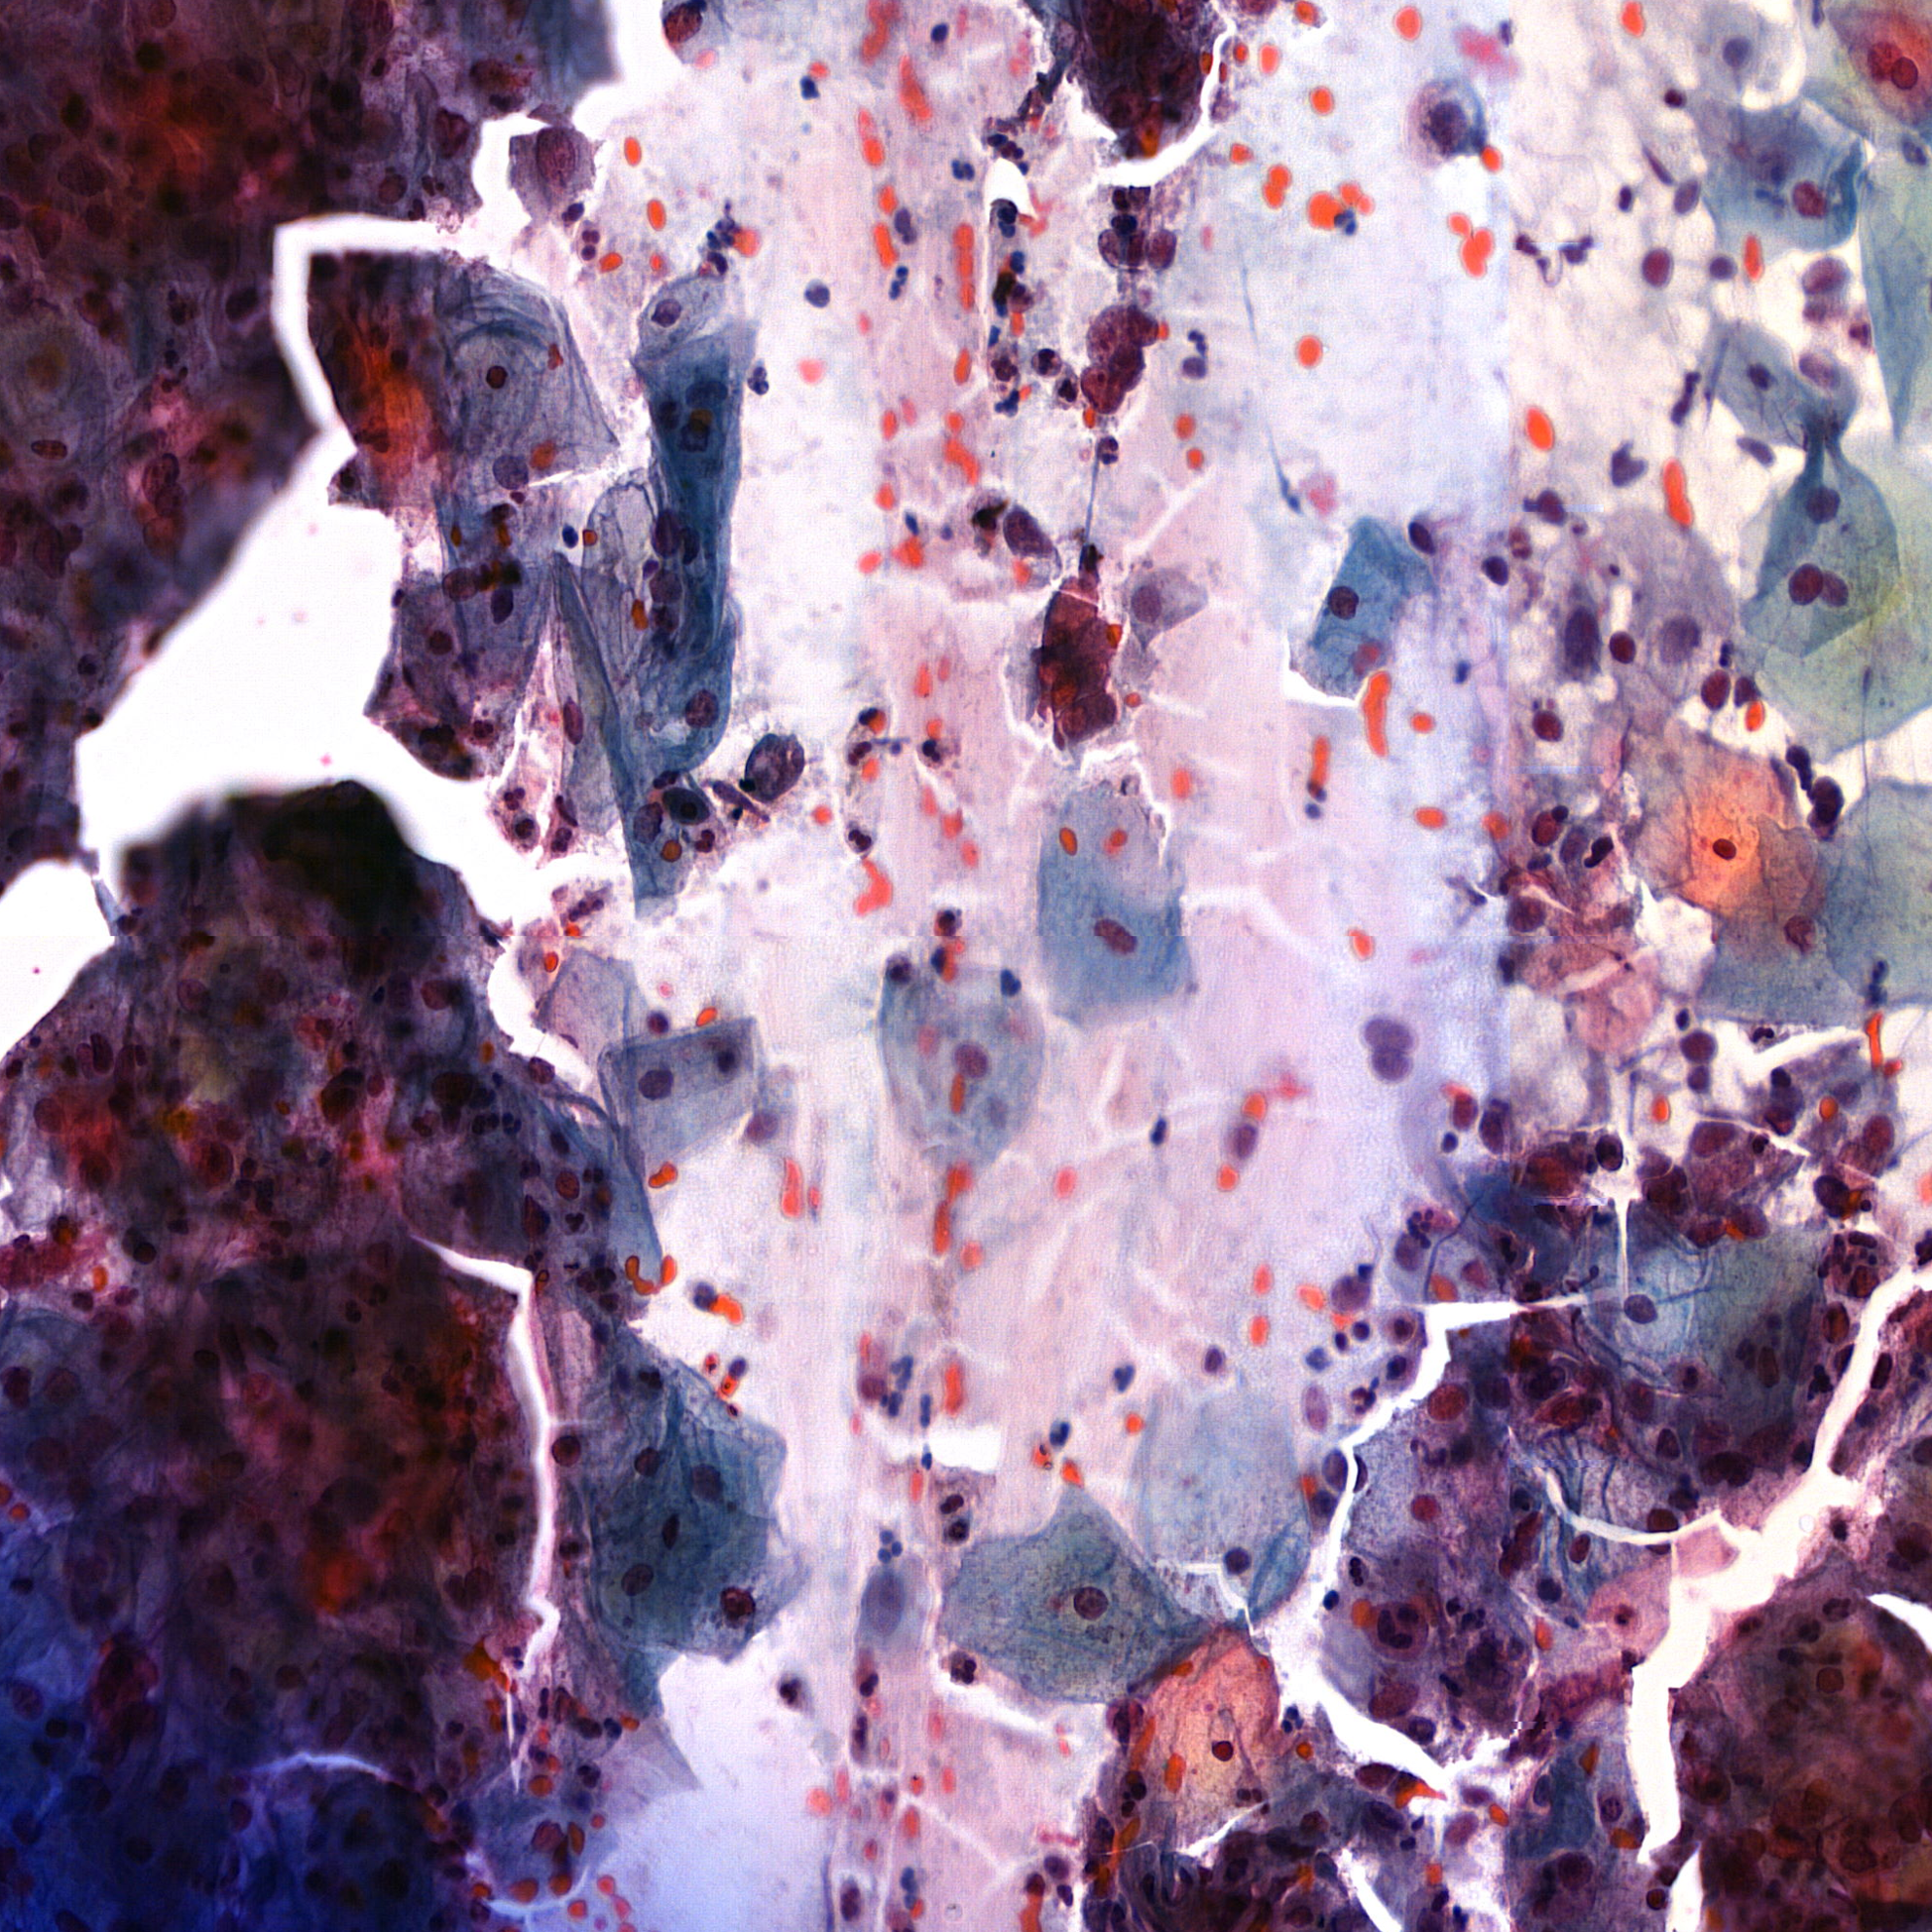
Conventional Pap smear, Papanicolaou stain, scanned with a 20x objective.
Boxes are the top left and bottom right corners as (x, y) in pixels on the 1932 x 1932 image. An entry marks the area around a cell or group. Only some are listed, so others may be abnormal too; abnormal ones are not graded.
Abnormal cells (epithelial cell abnormality): (0, 486), (232, 713)
Normal cells (NILM): (1780, 147), (1932, 508); (928, 763), (1272, 1100); (1494, 1459), (1761, 1739); (0, 1474), (159, 1753)